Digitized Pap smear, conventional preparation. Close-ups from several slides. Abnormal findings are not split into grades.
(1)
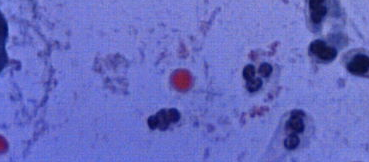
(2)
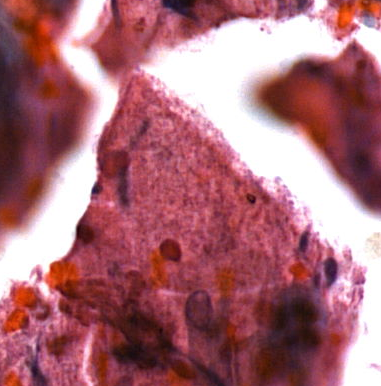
{"image_1": "not interpretable", "image_2": "not interpretable"}